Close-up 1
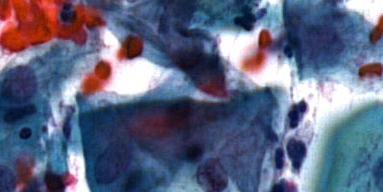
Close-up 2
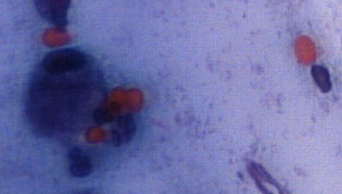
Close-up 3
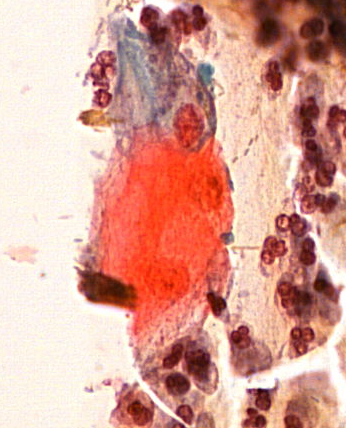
Papanicolaou-stained cervical smear.
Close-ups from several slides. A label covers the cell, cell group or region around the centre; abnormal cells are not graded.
Close-up 1: unsuitable for assessment
Close-up 2: unsuitable for assessment
Close-up 3: epithelial cell abnormality